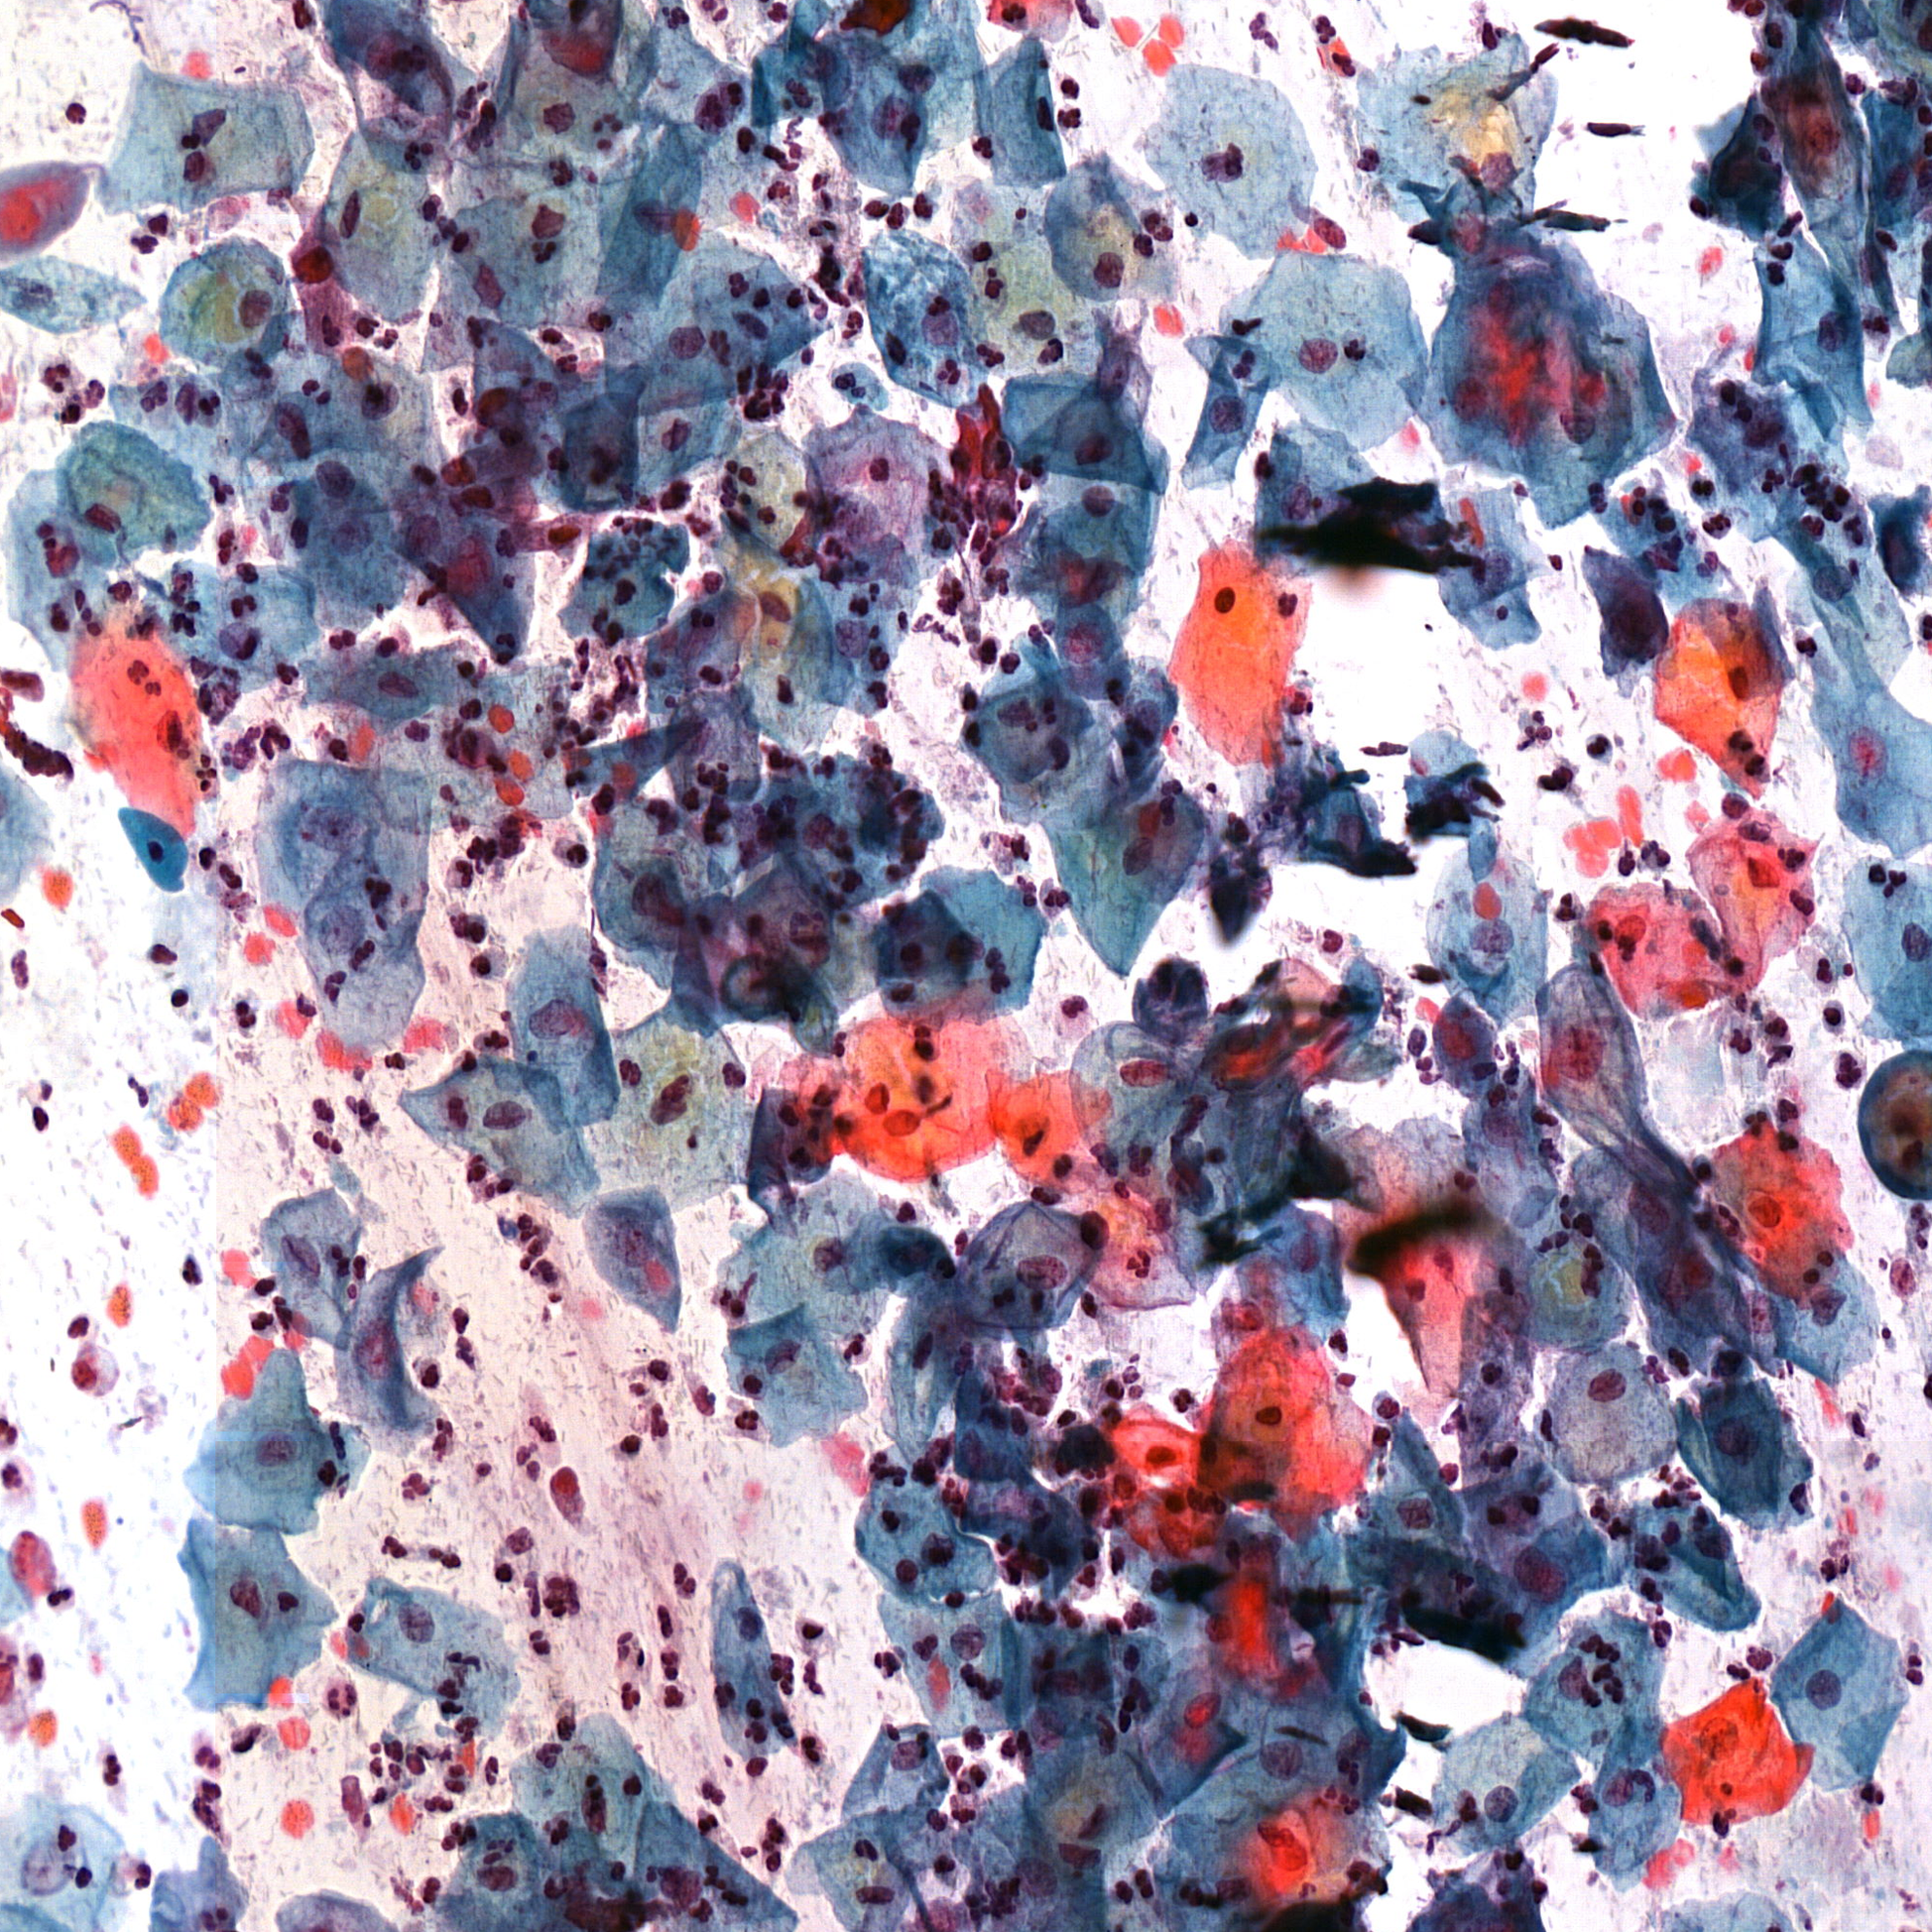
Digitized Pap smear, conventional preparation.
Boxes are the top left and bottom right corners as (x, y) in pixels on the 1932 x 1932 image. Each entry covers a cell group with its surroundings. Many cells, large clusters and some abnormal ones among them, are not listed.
- (4, 0), (402, 300): normal cells (NILM)
- (279, 321), (508, 601): epithelial cell abnormality
- (1389, 529), (1614, 731): normal cells (NILM)
- (694, 521), (980, 808): normal cells (NILM)
- (532, 813), (773, 1051): epithelial cell abnormality
- (783, 782), (1126, 1127): normal cells (NILM)
- (1463, 890), (1729, 1207): epithelial cell abnormality